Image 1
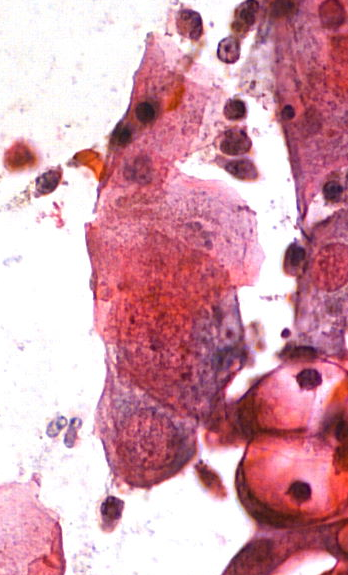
Digitized Pap smear, conventional preparation.
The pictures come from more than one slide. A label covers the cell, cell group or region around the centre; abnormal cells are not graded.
Read as not interpretable.
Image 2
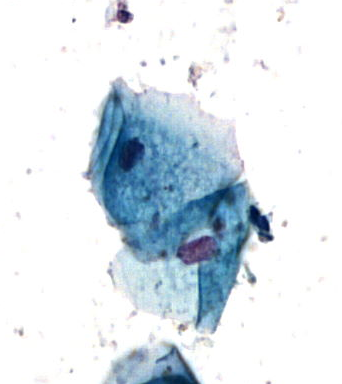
Read as no epithelial abnormality (NILM).
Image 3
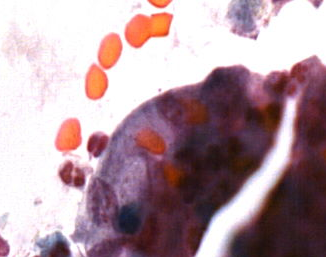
Seen here: not interpretable.
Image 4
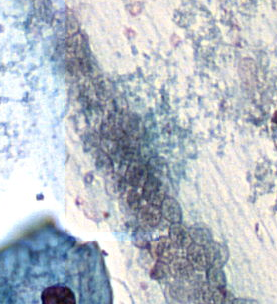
Not interpretable.
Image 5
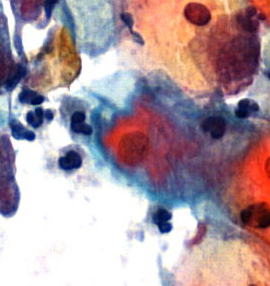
Not interpretable.